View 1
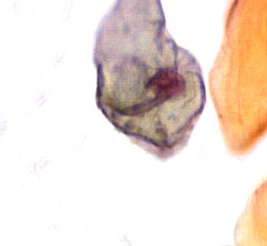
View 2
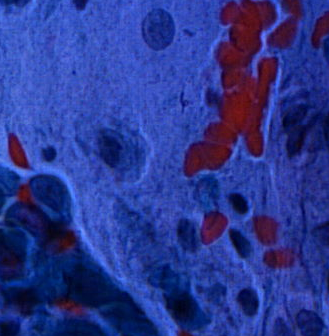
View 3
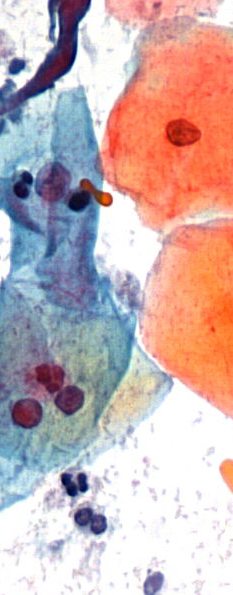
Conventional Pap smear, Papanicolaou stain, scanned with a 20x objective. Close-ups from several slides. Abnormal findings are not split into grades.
View 1: negative for intraepithelial lesion or malignancy (NILM)
View 2: unsuitable for assessment
View 3: negative for intraepithelial lesion or malignancy (NILM)